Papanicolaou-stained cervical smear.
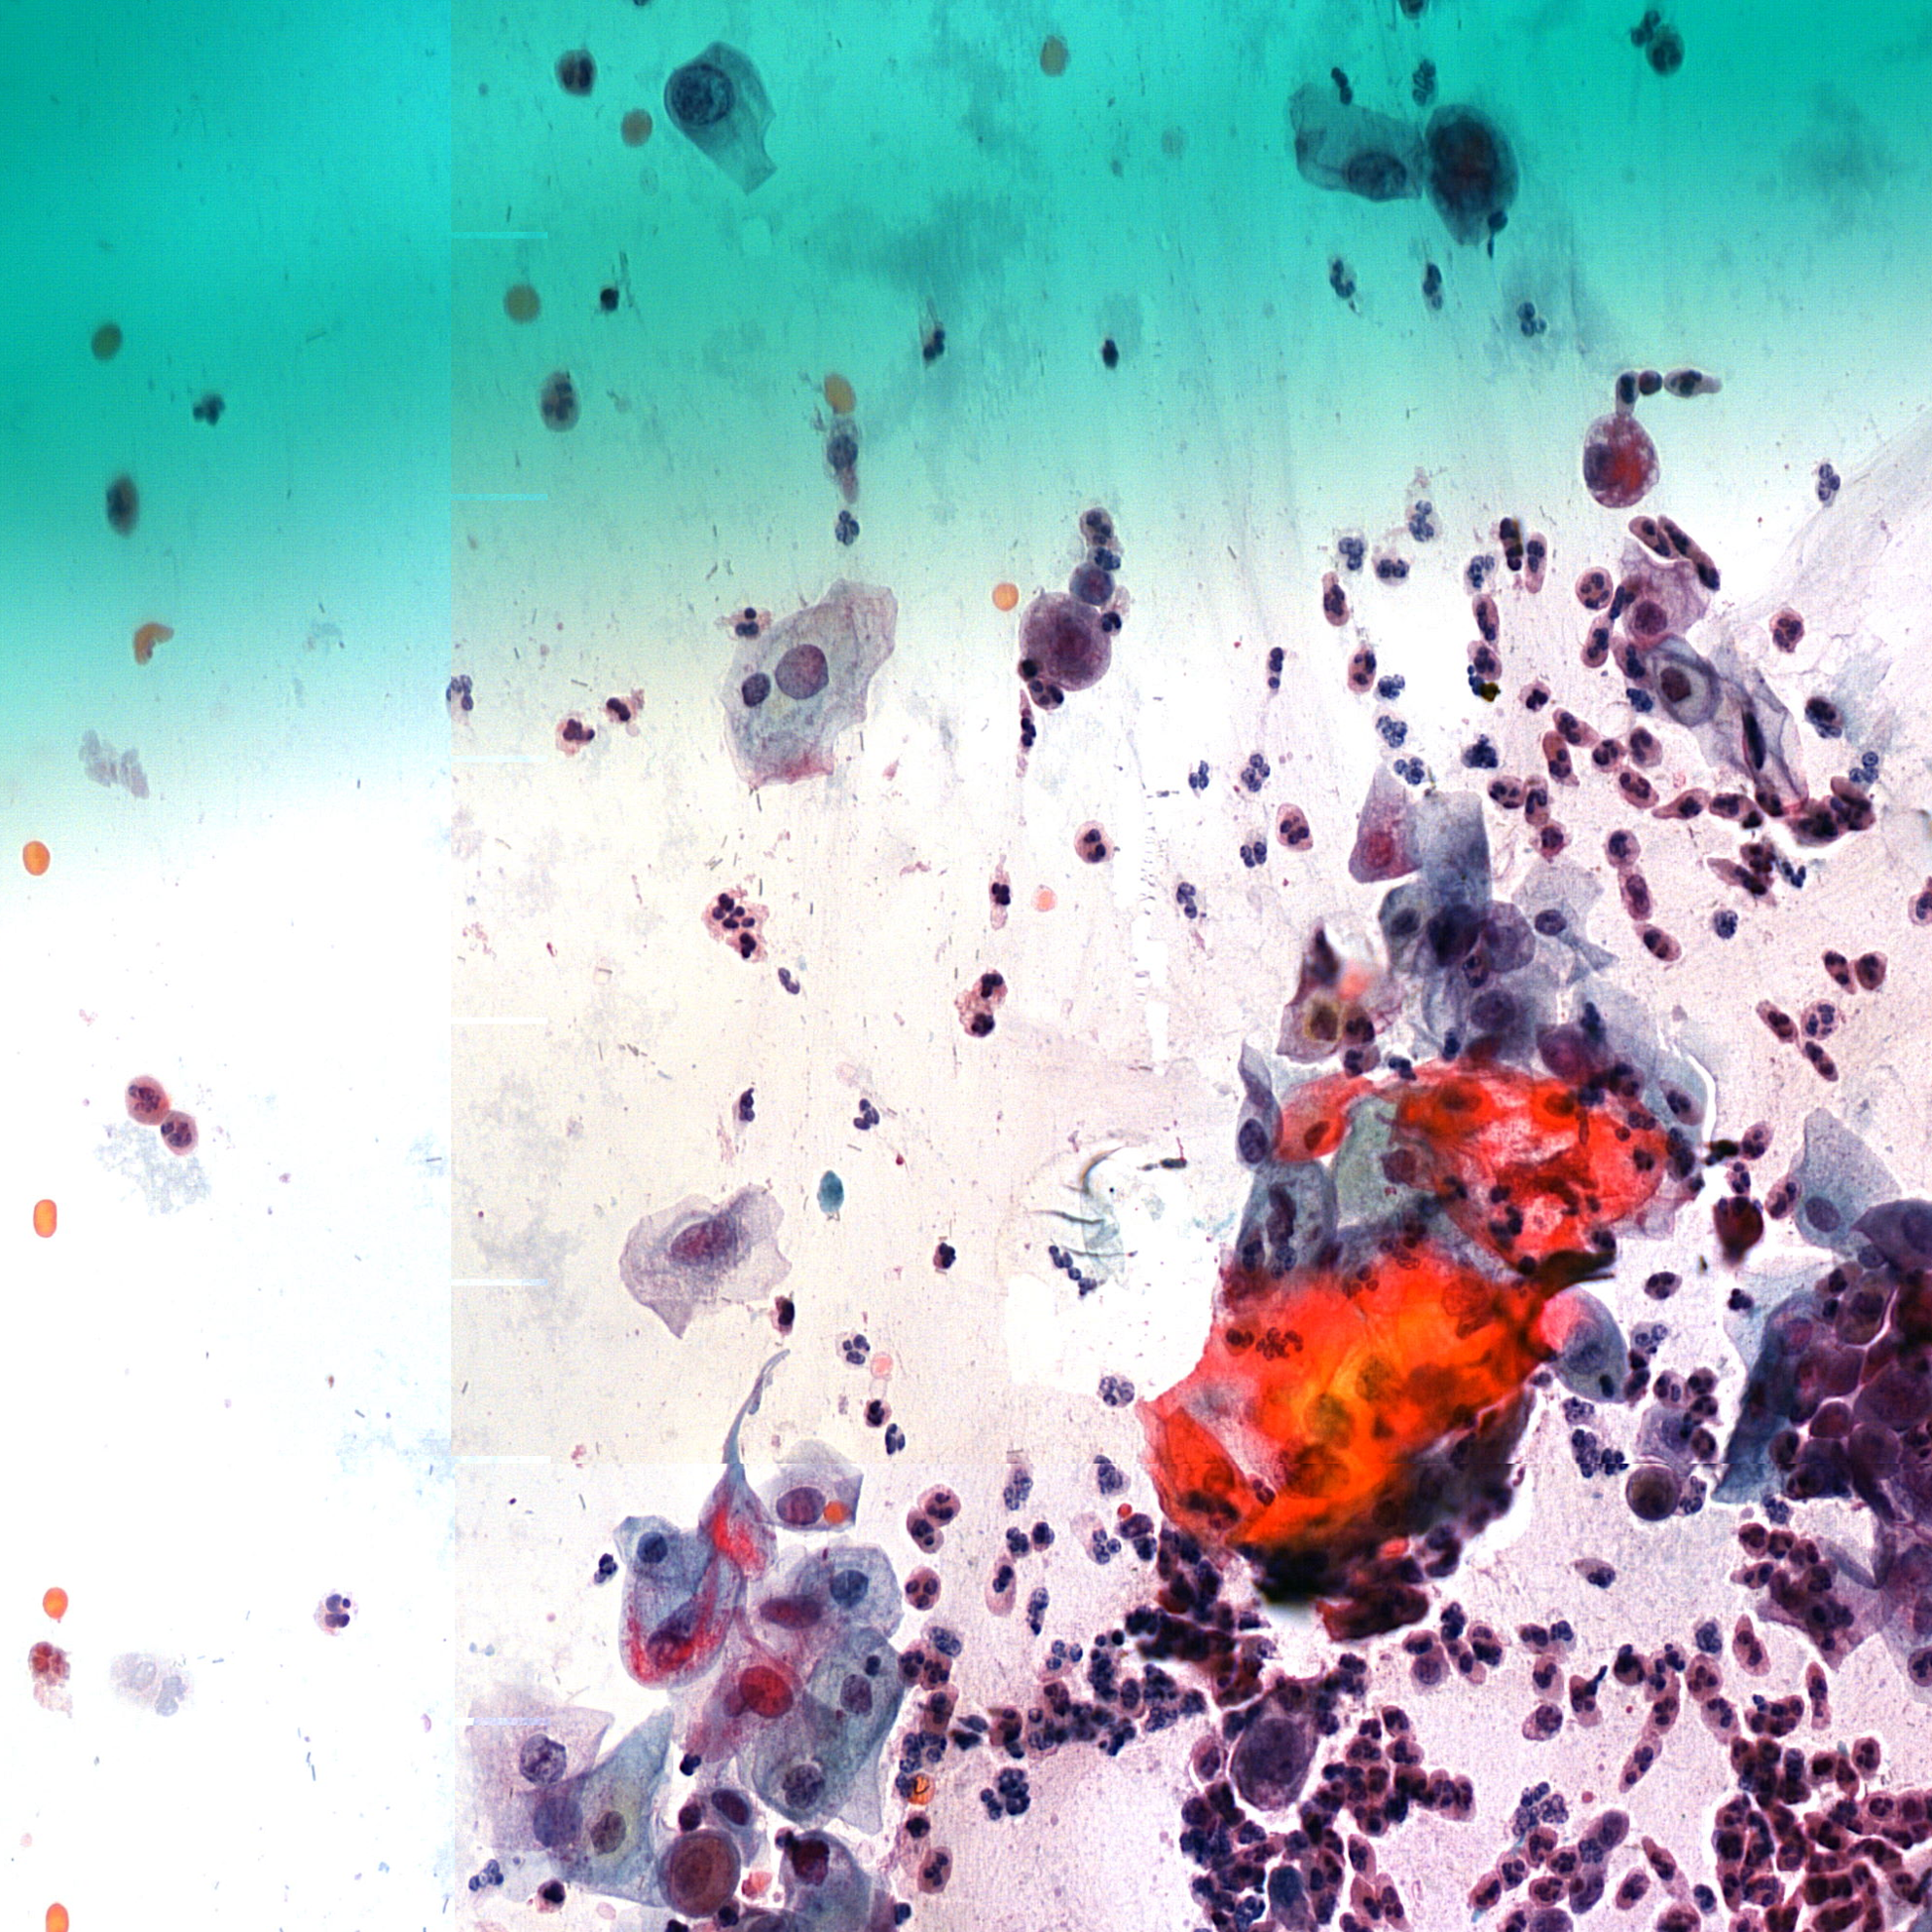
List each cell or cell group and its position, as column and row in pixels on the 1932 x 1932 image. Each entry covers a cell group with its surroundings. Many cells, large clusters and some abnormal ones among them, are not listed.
- column 1064, row 633: normal cells (NILM)
- column 1523, row 678: not interpretable
- column 695, row 1299: abnormal epithelial cells
- column 691, row 1596: abnormal epithelial cells
- column 1563, row 1642: not interpretable
- column 934, row 1824: abnormal epithelial cells